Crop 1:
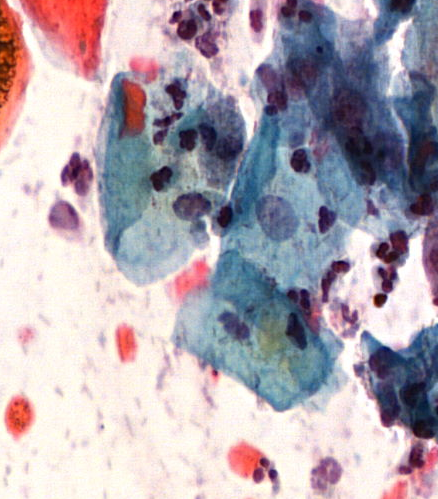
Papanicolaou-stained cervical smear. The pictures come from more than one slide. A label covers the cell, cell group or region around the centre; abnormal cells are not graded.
Negative for intraepithelial lesion or malignancy (NILM).
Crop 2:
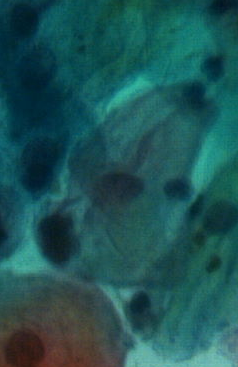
Seen here: negative for intraepithelial lesion or malignancy (NILM).
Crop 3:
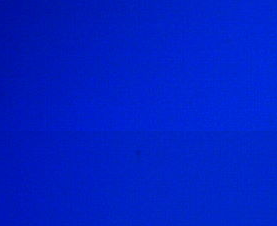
Read as not suitable for evaluation.